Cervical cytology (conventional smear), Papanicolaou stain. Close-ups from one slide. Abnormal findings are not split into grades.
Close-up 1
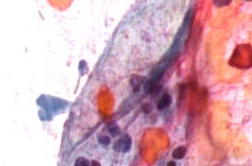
Seen here: epithelial cell abnormality.
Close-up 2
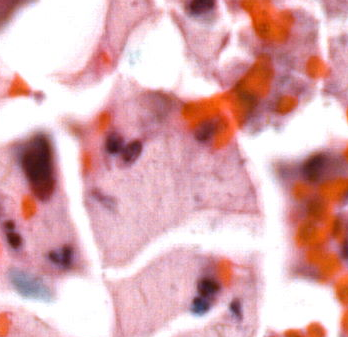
Not suitable for evaluation.
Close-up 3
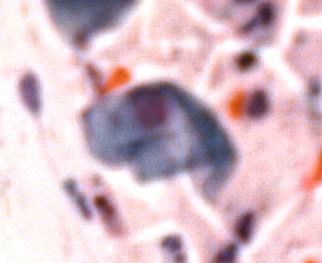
Read as not suitable for evaluation.
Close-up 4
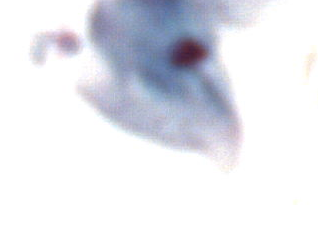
Seen here: not suitable for evaluation.
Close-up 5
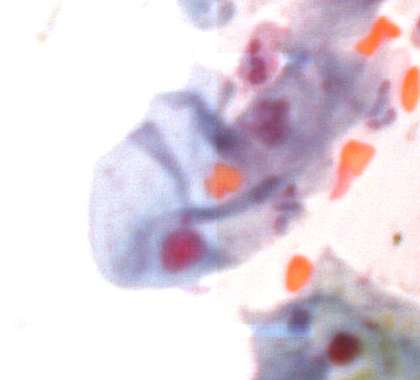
Interpretation: not suitable for evaluation.
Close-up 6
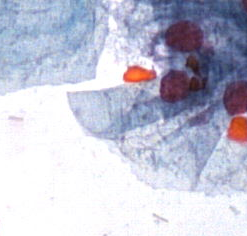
Read as not suitable for evaluation.
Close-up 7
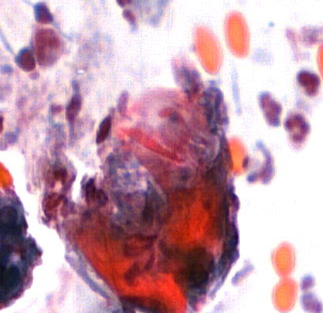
Interpretation: not suitable for evaluation.
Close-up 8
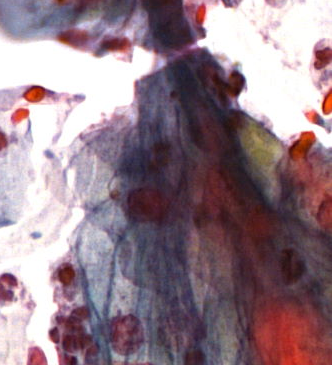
Seen here: not suitable for evaluation.